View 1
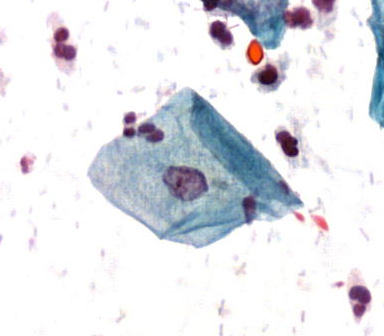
Digitized Pap smear, conventional preparation.
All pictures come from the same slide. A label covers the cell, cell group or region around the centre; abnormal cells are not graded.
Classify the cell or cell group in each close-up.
Abnormal epithelial cells.
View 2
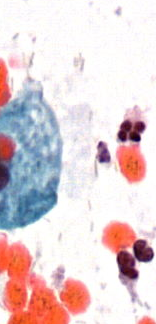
Seen here: not interpretable.
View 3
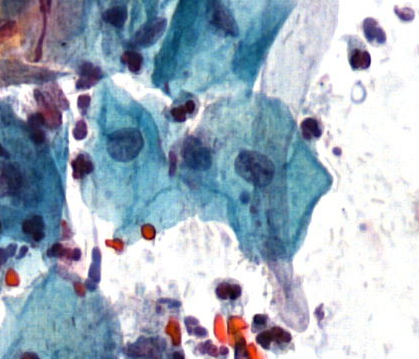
Abnormal epithelial cells.
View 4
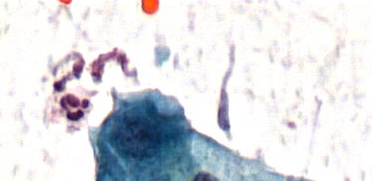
Read as abnormal epithelial cells.
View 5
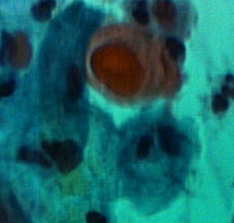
Read as abnormal epithelial cells.
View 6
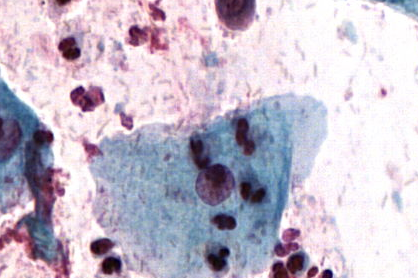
Classified as negative for intraepithelial lesion or malignancy (NILM).
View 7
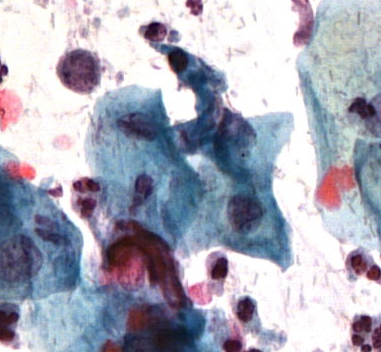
Seen here: negative for intraepithelial lesion or malignancy (NILM).
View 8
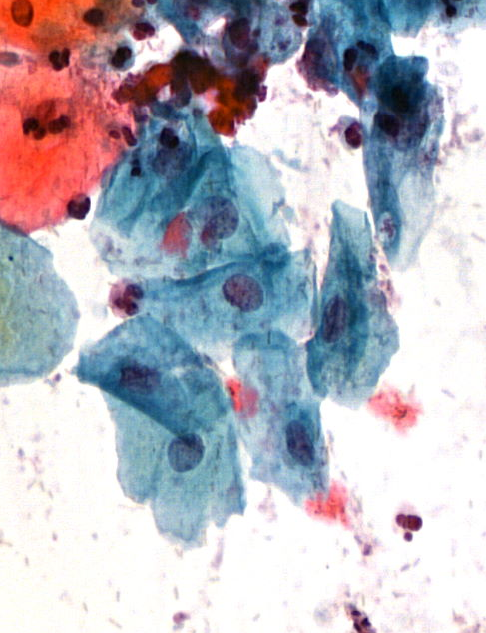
Read as abnormal epithelial cells.